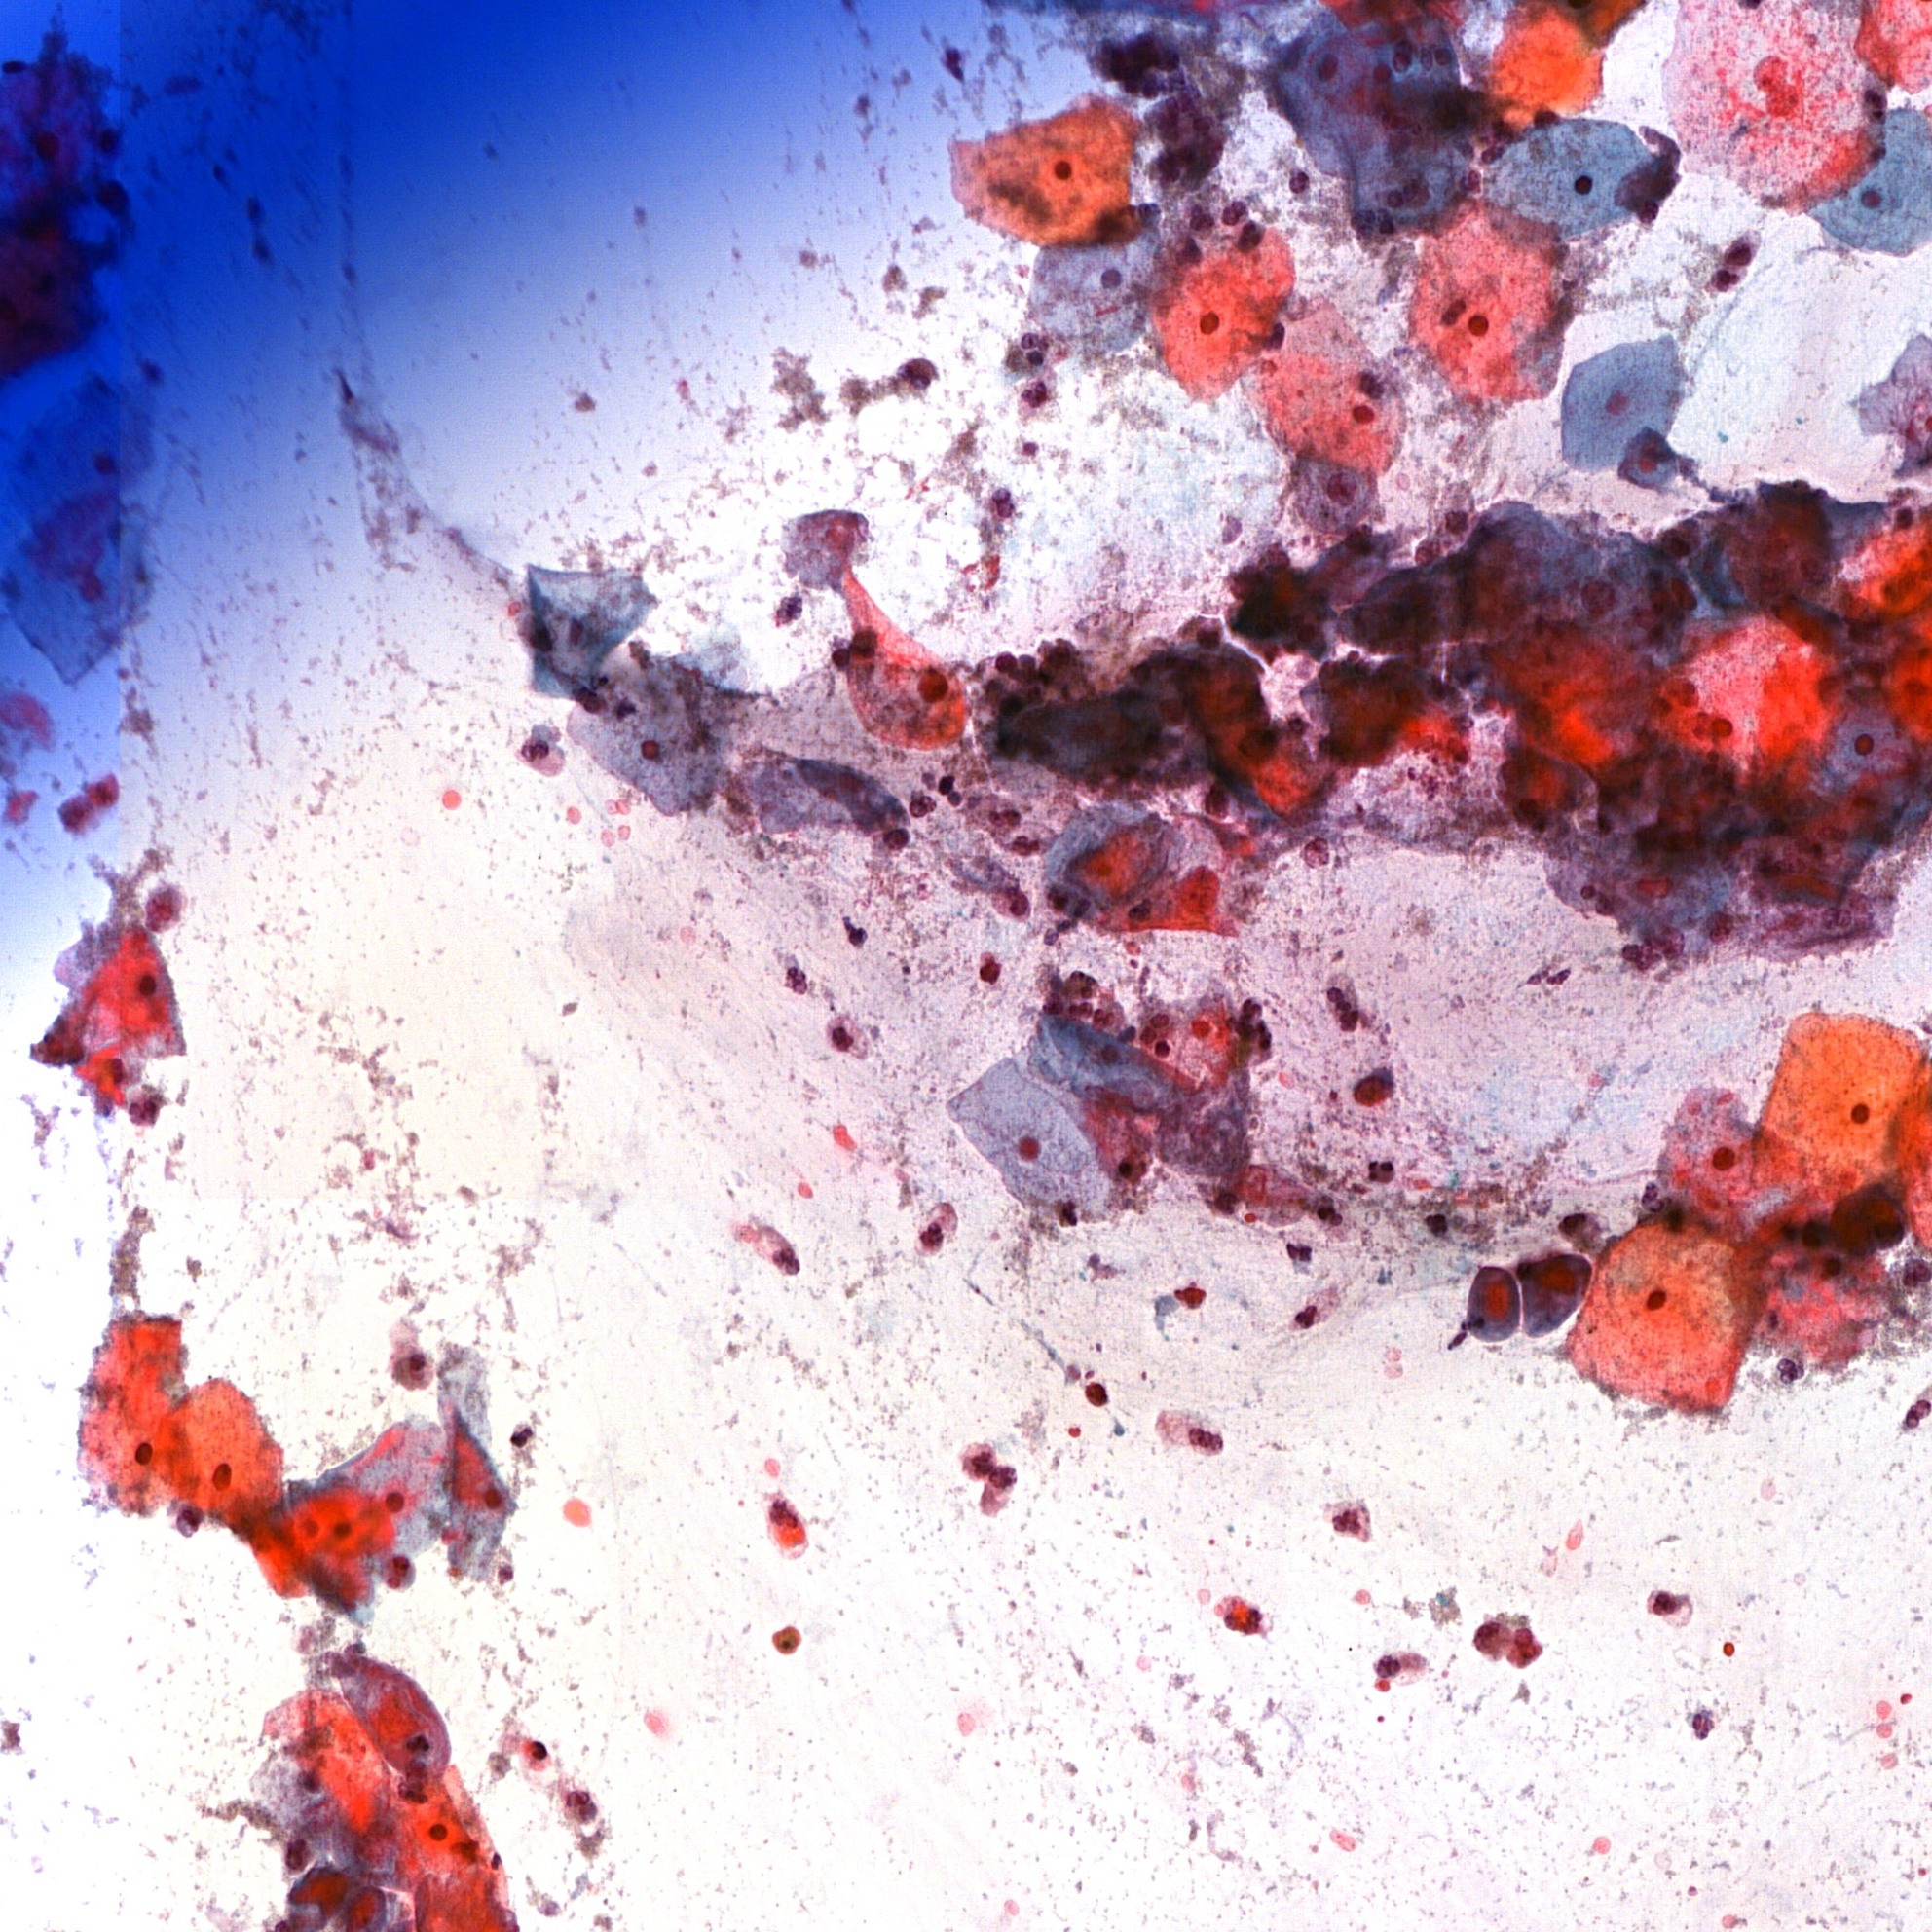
Papanicolaou-stained cervical smear.
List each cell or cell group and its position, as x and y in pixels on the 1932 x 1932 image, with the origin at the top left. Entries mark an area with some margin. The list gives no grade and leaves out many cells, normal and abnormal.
Normal cells (NILM) at x=1756, y=169
Normal cells (NILM) at x=1272, y=289
Normal cells (NILM) at x=1620, y=409
Normal cells (NILM) at x=45, y=617
Normal cells (NILM) at x=100, y=987
Normal cells (NILM) at x=1240, y=1166
Not interpretable at x=1079, y=1363
Normal cells (NILM) at x=388, y=1752